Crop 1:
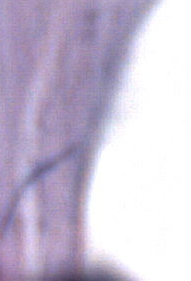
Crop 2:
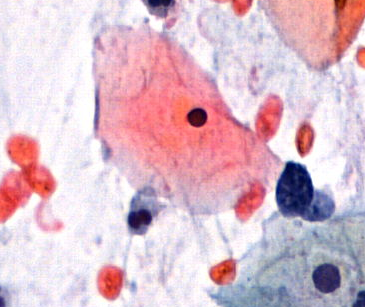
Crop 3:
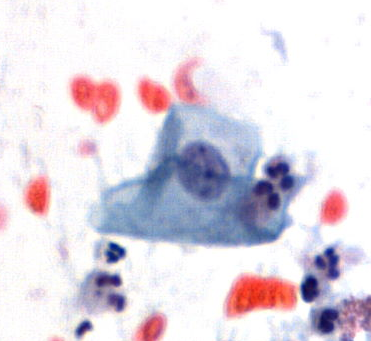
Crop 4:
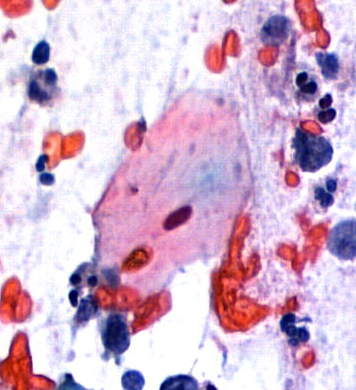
Conventional Pap smear, Papanicolaou stain, scanned with a 20x objective.
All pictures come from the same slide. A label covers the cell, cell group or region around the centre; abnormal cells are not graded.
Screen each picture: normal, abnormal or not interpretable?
Crop 1: not suitable for evaluation
Crop 2: normal cells (NILM)
Crop 3: normal cells (NILM)
Crop 4: normal cells (NILM)